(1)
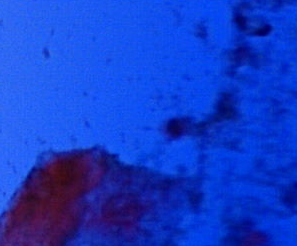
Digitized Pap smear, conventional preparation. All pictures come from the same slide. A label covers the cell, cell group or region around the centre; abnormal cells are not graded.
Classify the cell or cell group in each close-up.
Seen here: not interpretable.
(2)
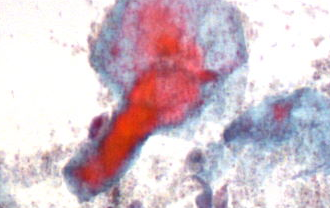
Not interpretable.
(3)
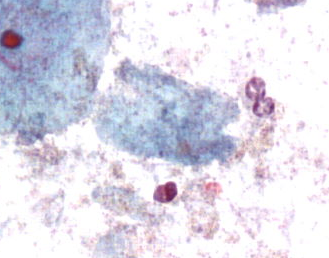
Seen here: not interpretable.